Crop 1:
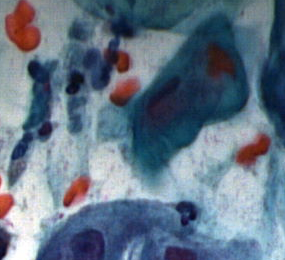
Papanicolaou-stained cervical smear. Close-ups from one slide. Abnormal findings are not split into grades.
Screening result: normal, NILM
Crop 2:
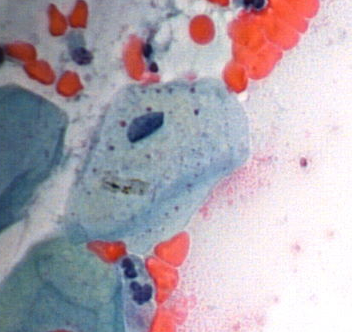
Screening result: abnormal epithelial cells
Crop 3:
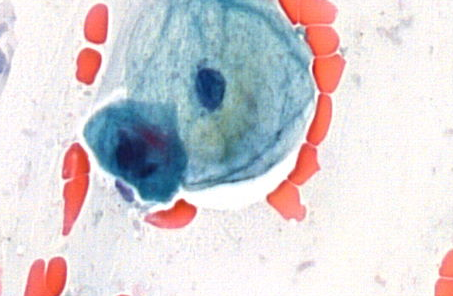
Screening result: normal, NILM